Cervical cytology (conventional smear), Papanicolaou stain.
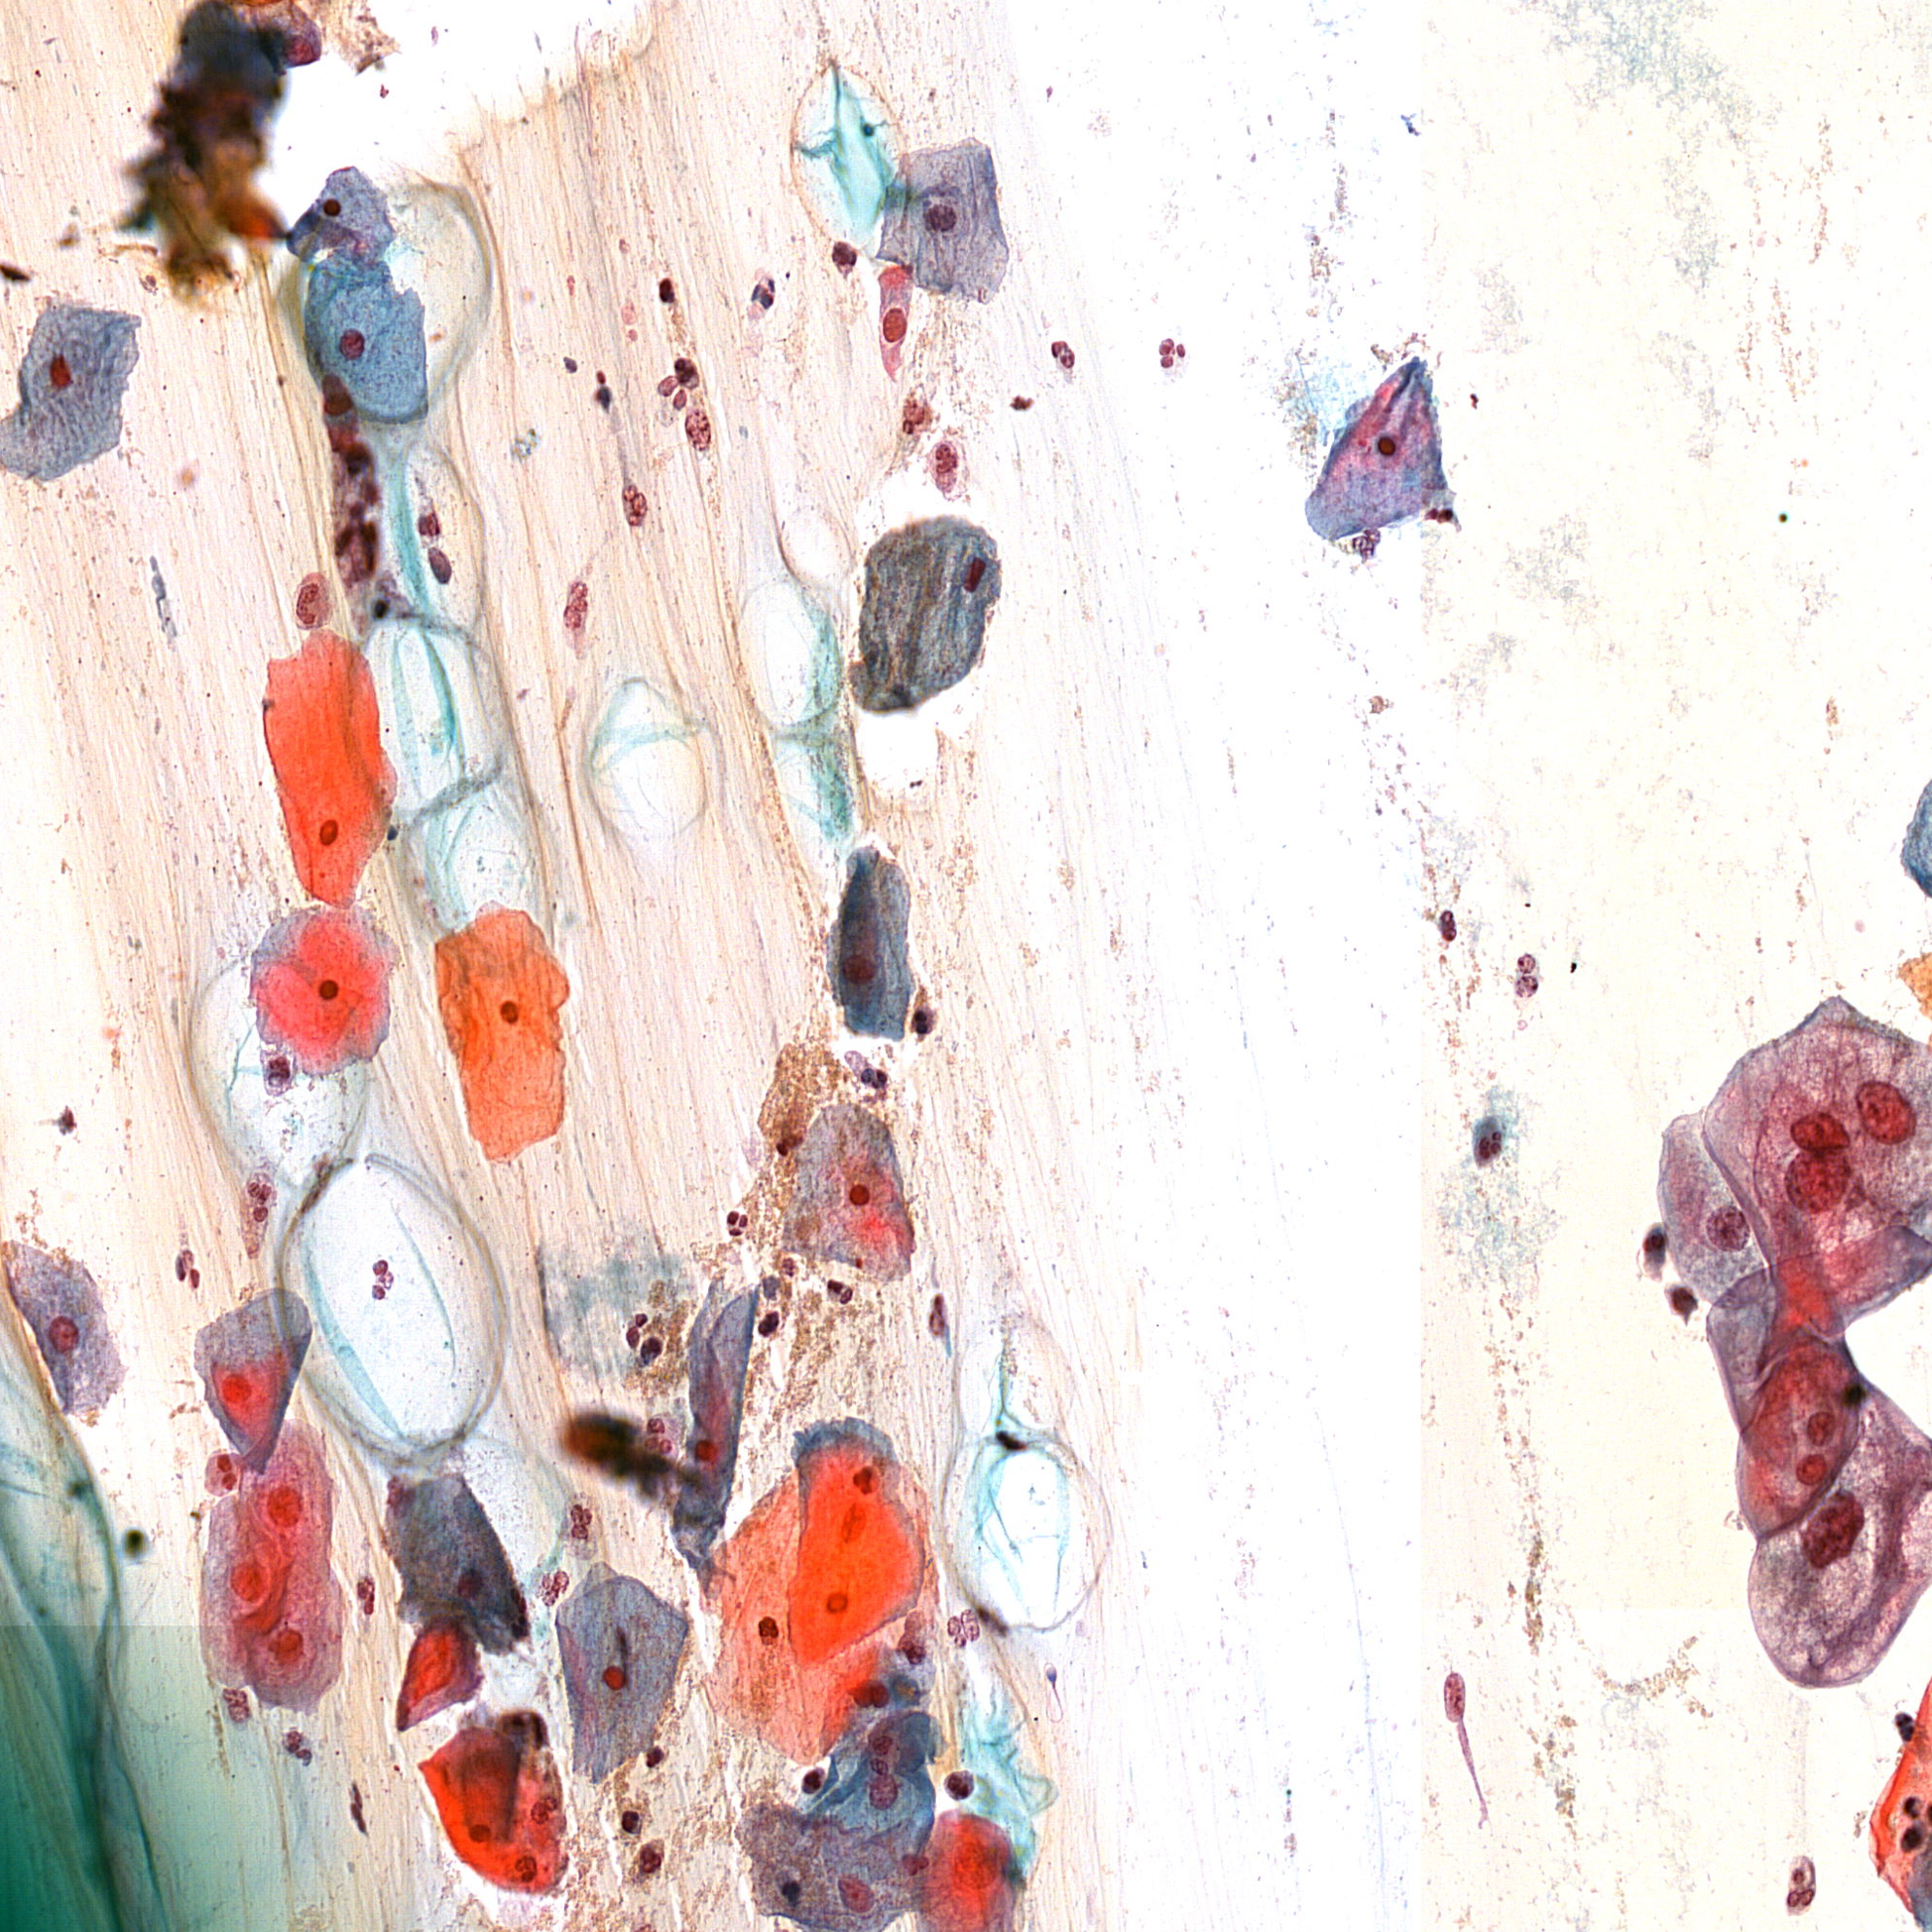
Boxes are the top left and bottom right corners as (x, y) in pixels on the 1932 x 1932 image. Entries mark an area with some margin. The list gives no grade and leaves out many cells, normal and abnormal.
Abnormal epithelial cells: (113, 1384), (436, 1795)
Normal cells (NILM): (1212, 399), (1436, 629); (332, 1638), (671, 1932)